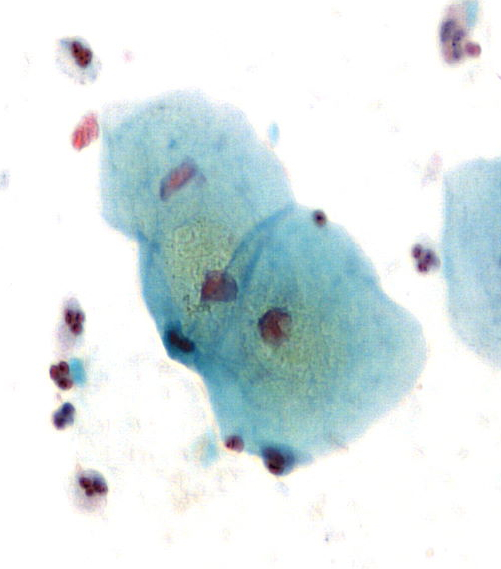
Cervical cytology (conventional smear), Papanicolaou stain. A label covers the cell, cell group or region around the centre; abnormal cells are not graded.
Screening result: negative for intraepithelial lesion or malignancy (NILM)